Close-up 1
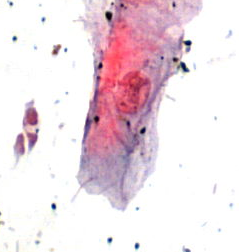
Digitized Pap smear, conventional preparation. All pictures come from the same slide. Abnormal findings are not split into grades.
Screening result: epithelial cell abnormality
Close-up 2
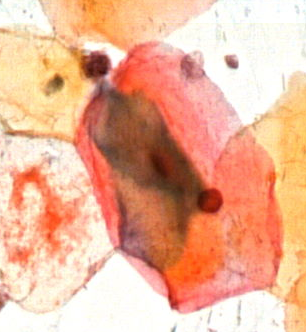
Screening result: normal, NILM
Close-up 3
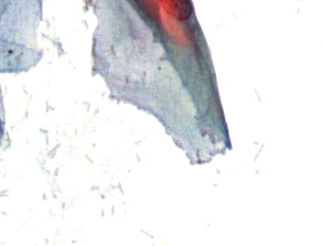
Screening result: normal, NILM
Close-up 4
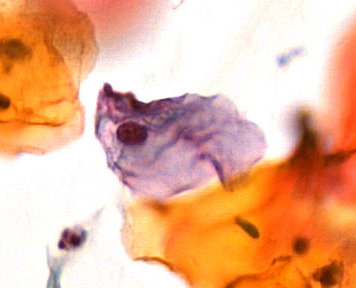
Screening result: normal, NILM
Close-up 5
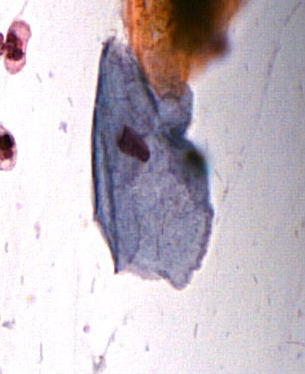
Screening result: normal, NILM